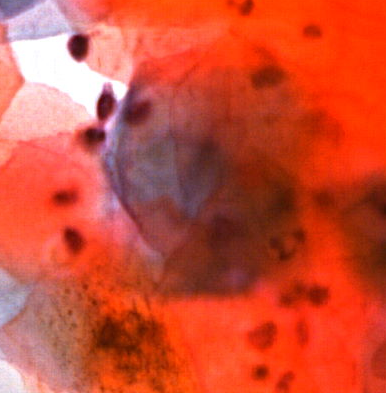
Conventional Pap smear, Papanicolaou stain, scanned with a 20x objective.
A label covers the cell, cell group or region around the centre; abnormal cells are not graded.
Screening result: not suitable for evaluation